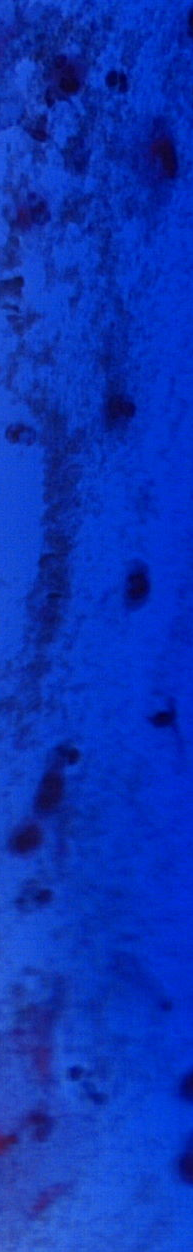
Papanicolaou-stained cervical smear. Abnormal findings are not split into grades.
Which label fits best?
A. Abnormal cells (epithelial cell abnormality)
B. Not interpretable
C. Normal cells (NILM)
B. Not interpretable